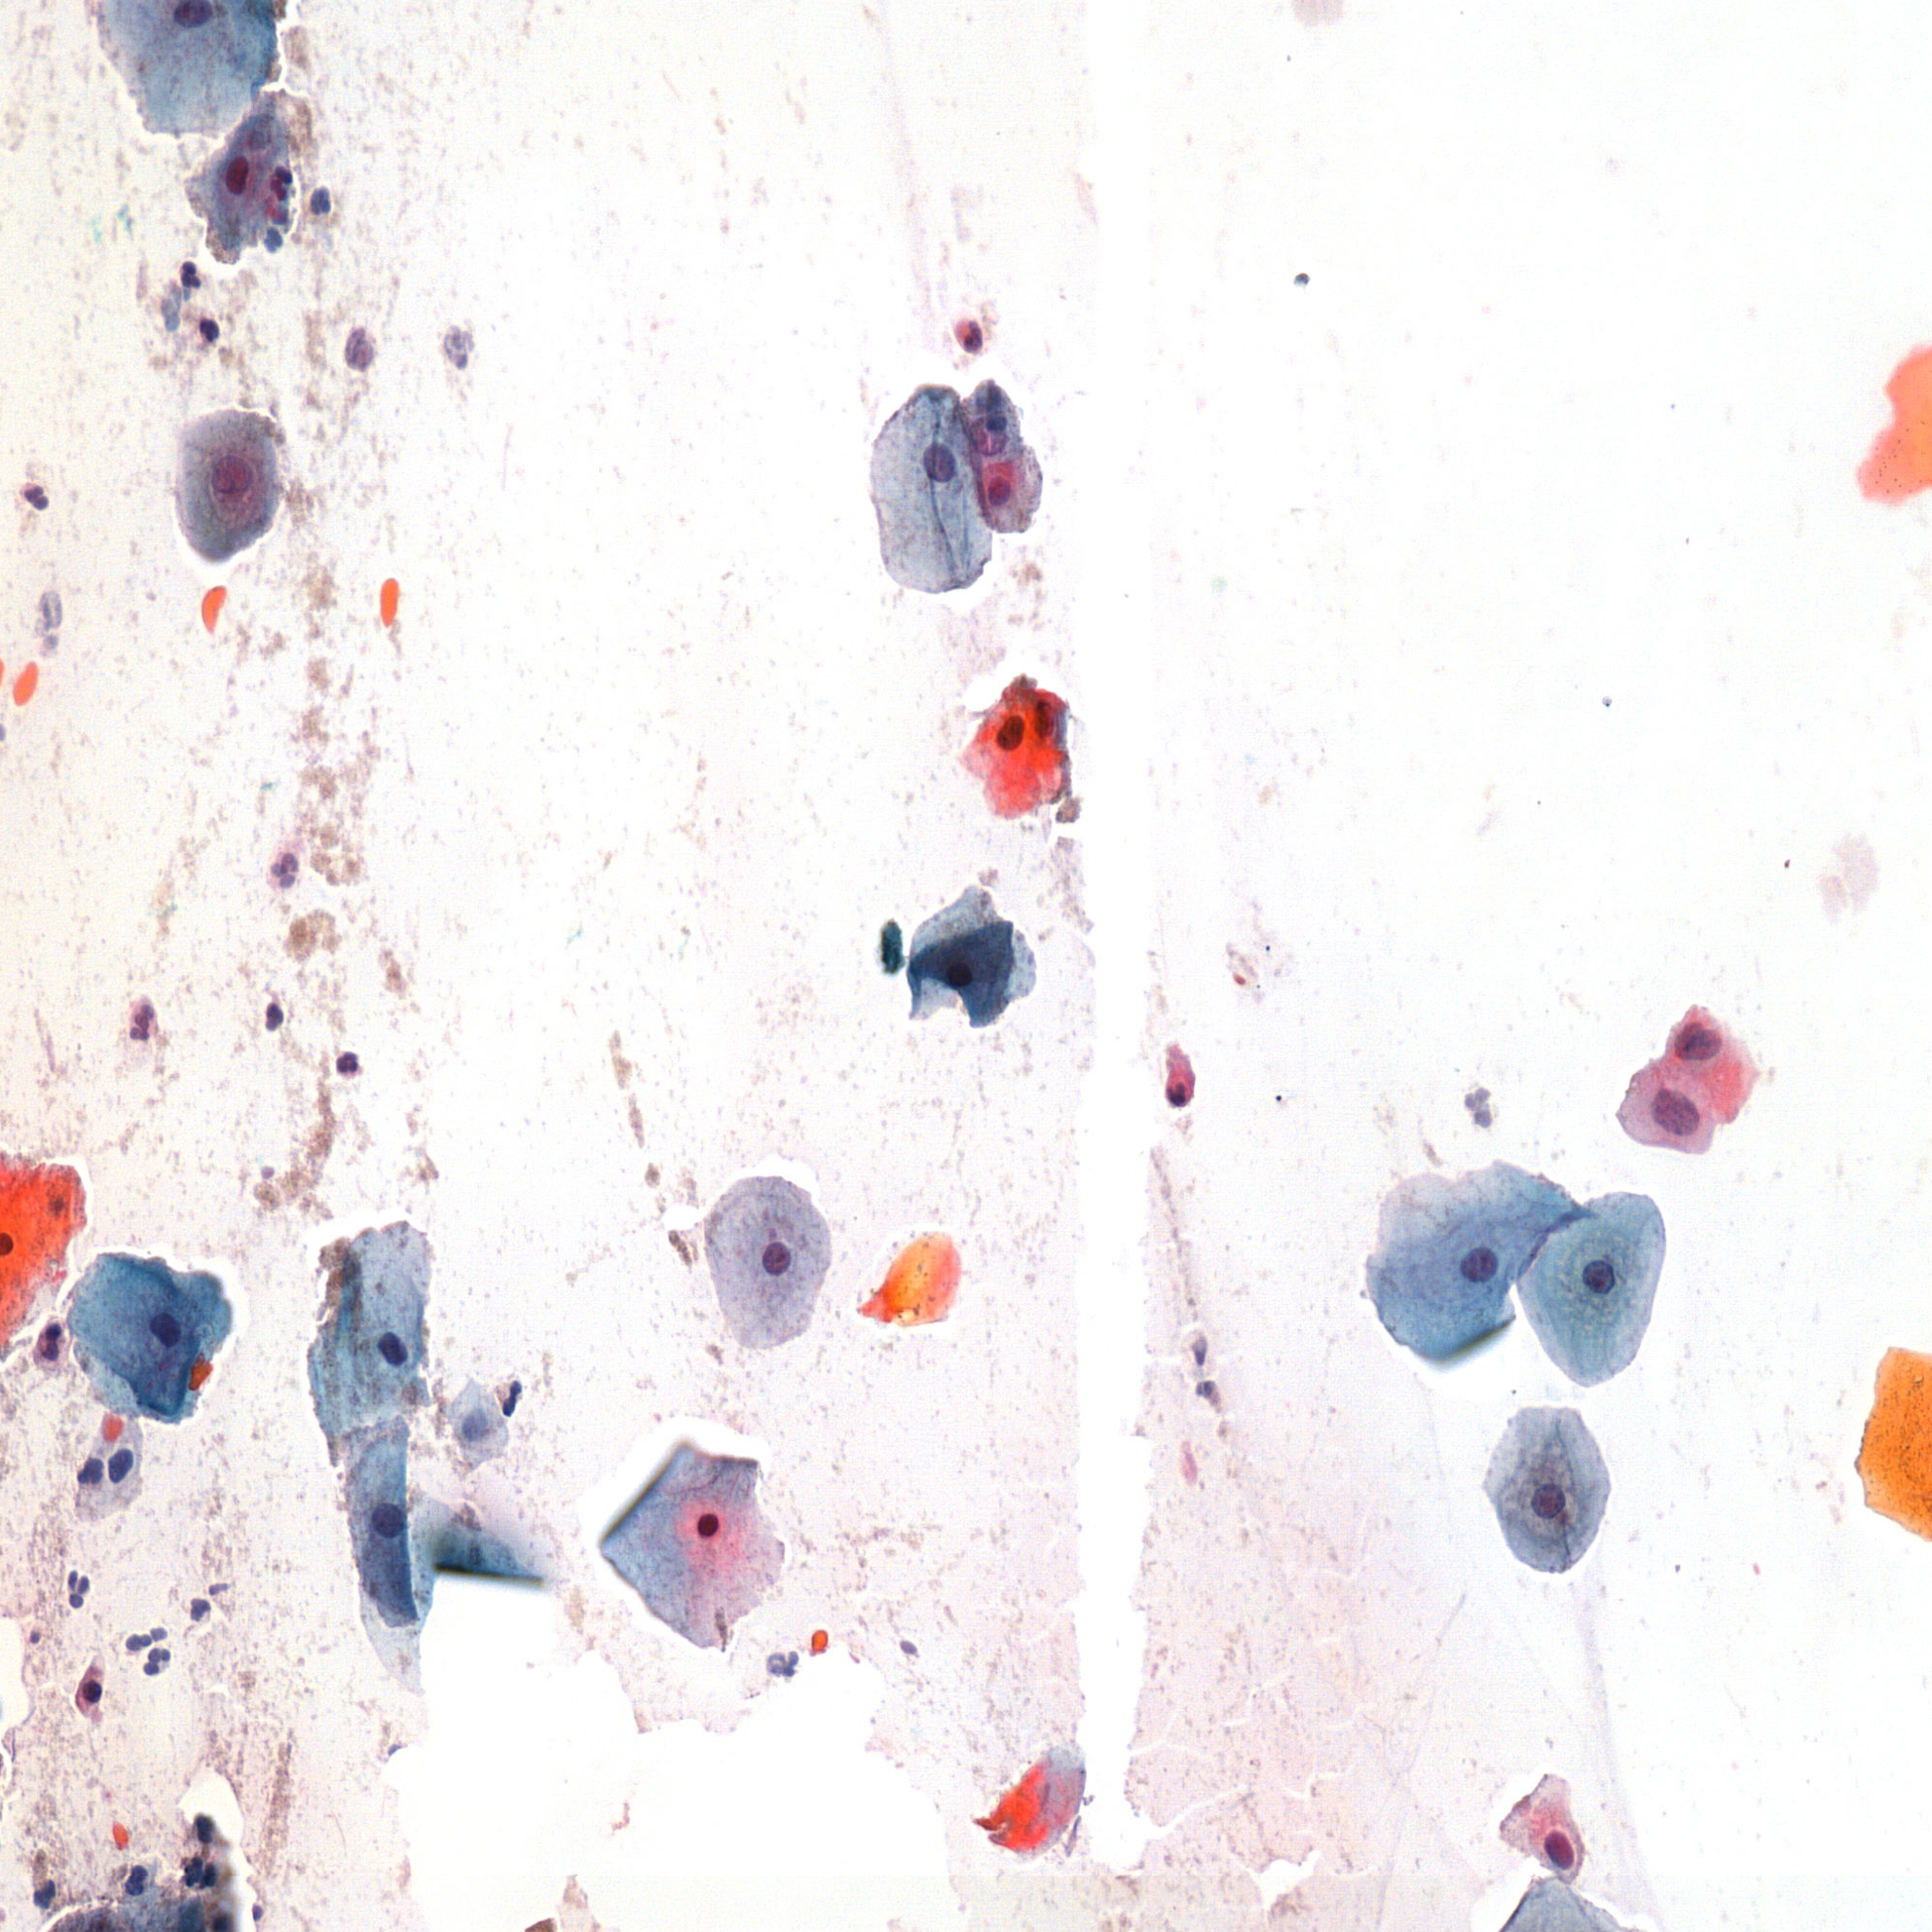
Conventional Pap smear, Papanicolaou stain, scanned with a 20x objective.
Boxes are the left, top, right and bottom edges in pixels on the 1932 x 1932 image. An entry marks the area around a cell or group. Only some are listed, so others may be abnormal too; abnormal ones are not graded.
1. Normal cells (NILM): left=815, top=307, right=1121, bottom=601
2. Epithelial cell abnormality: left=1527, top=914, right=1844, bottom=1238
3. Normal cells (NILM): left=0, top=1071, right=180, bottom=1446